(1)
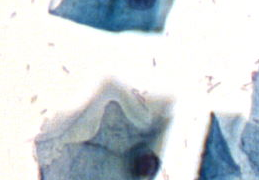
Digitized Pap smear, conventional preparation.
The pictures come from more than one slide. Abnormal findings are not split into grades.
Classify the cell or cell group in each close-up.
Not suitable for evaluation.
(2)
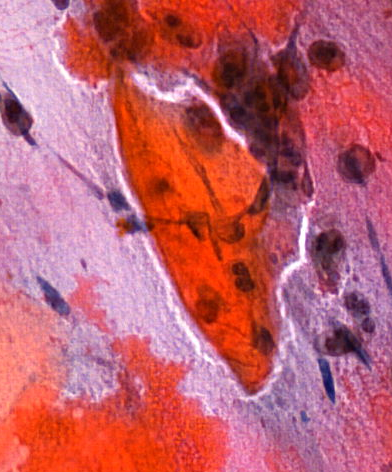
Not suitable for evaluation.